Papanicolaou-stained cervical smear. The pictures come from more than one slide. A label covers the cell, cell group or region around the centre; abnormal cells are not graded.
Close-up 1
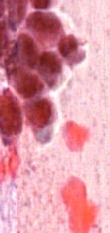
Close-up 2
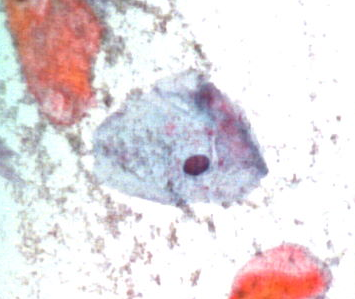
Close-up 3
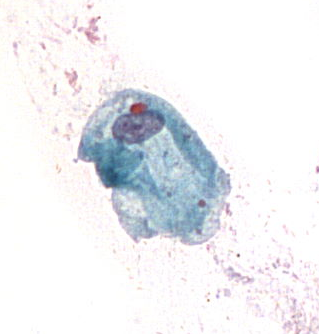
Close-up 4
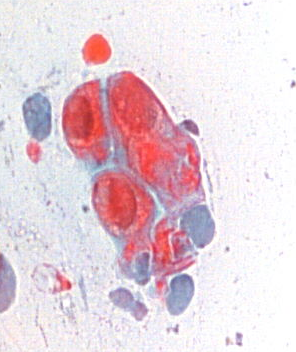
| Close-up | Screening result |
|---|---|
| 1 | not suitable for evaluation |
| 2 | no epithelial abnormality (NILM) |
| 3 | no epithelial abnormality (NILM) |
| 4 | epithelial cell abnormality |